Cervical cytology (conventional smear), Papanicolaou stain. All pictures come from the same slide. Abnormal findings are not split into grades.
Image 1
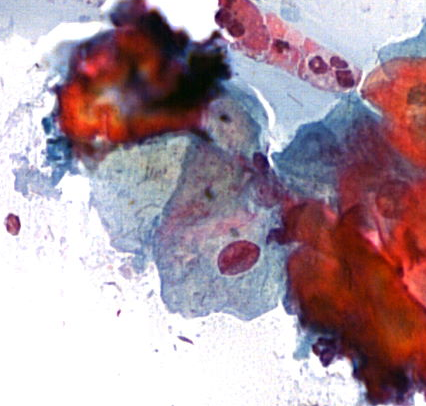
Classified as no epithelial abnormality (NILM).
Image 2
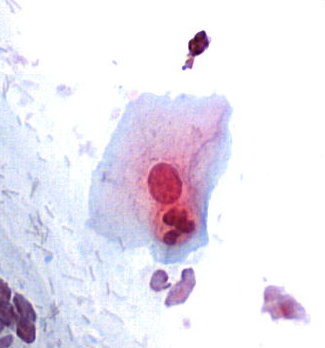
Interpretation: no epithelial abnormality (NILM).
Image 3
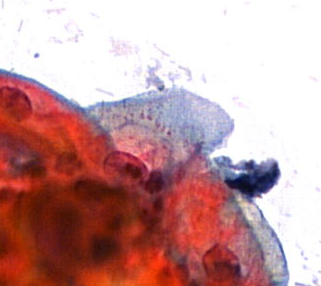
Seen here: no epithelial abnormality (NILM).
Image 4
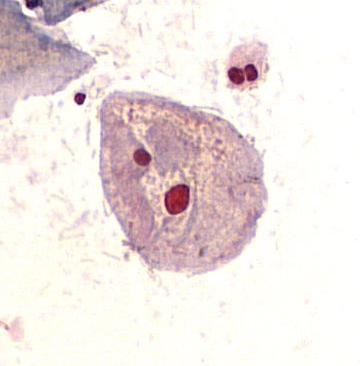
Read as no epithelial abnormality (NILM).
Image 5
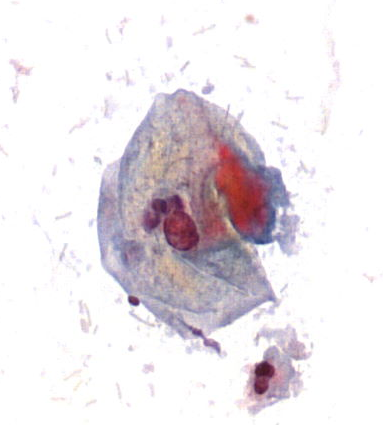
No epithelial abnormality (NILM).
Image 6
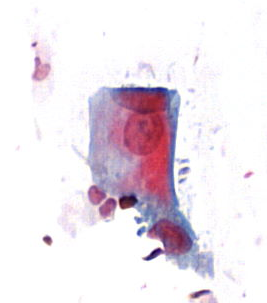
Interpretation: no epithelial abnormality (NILM).